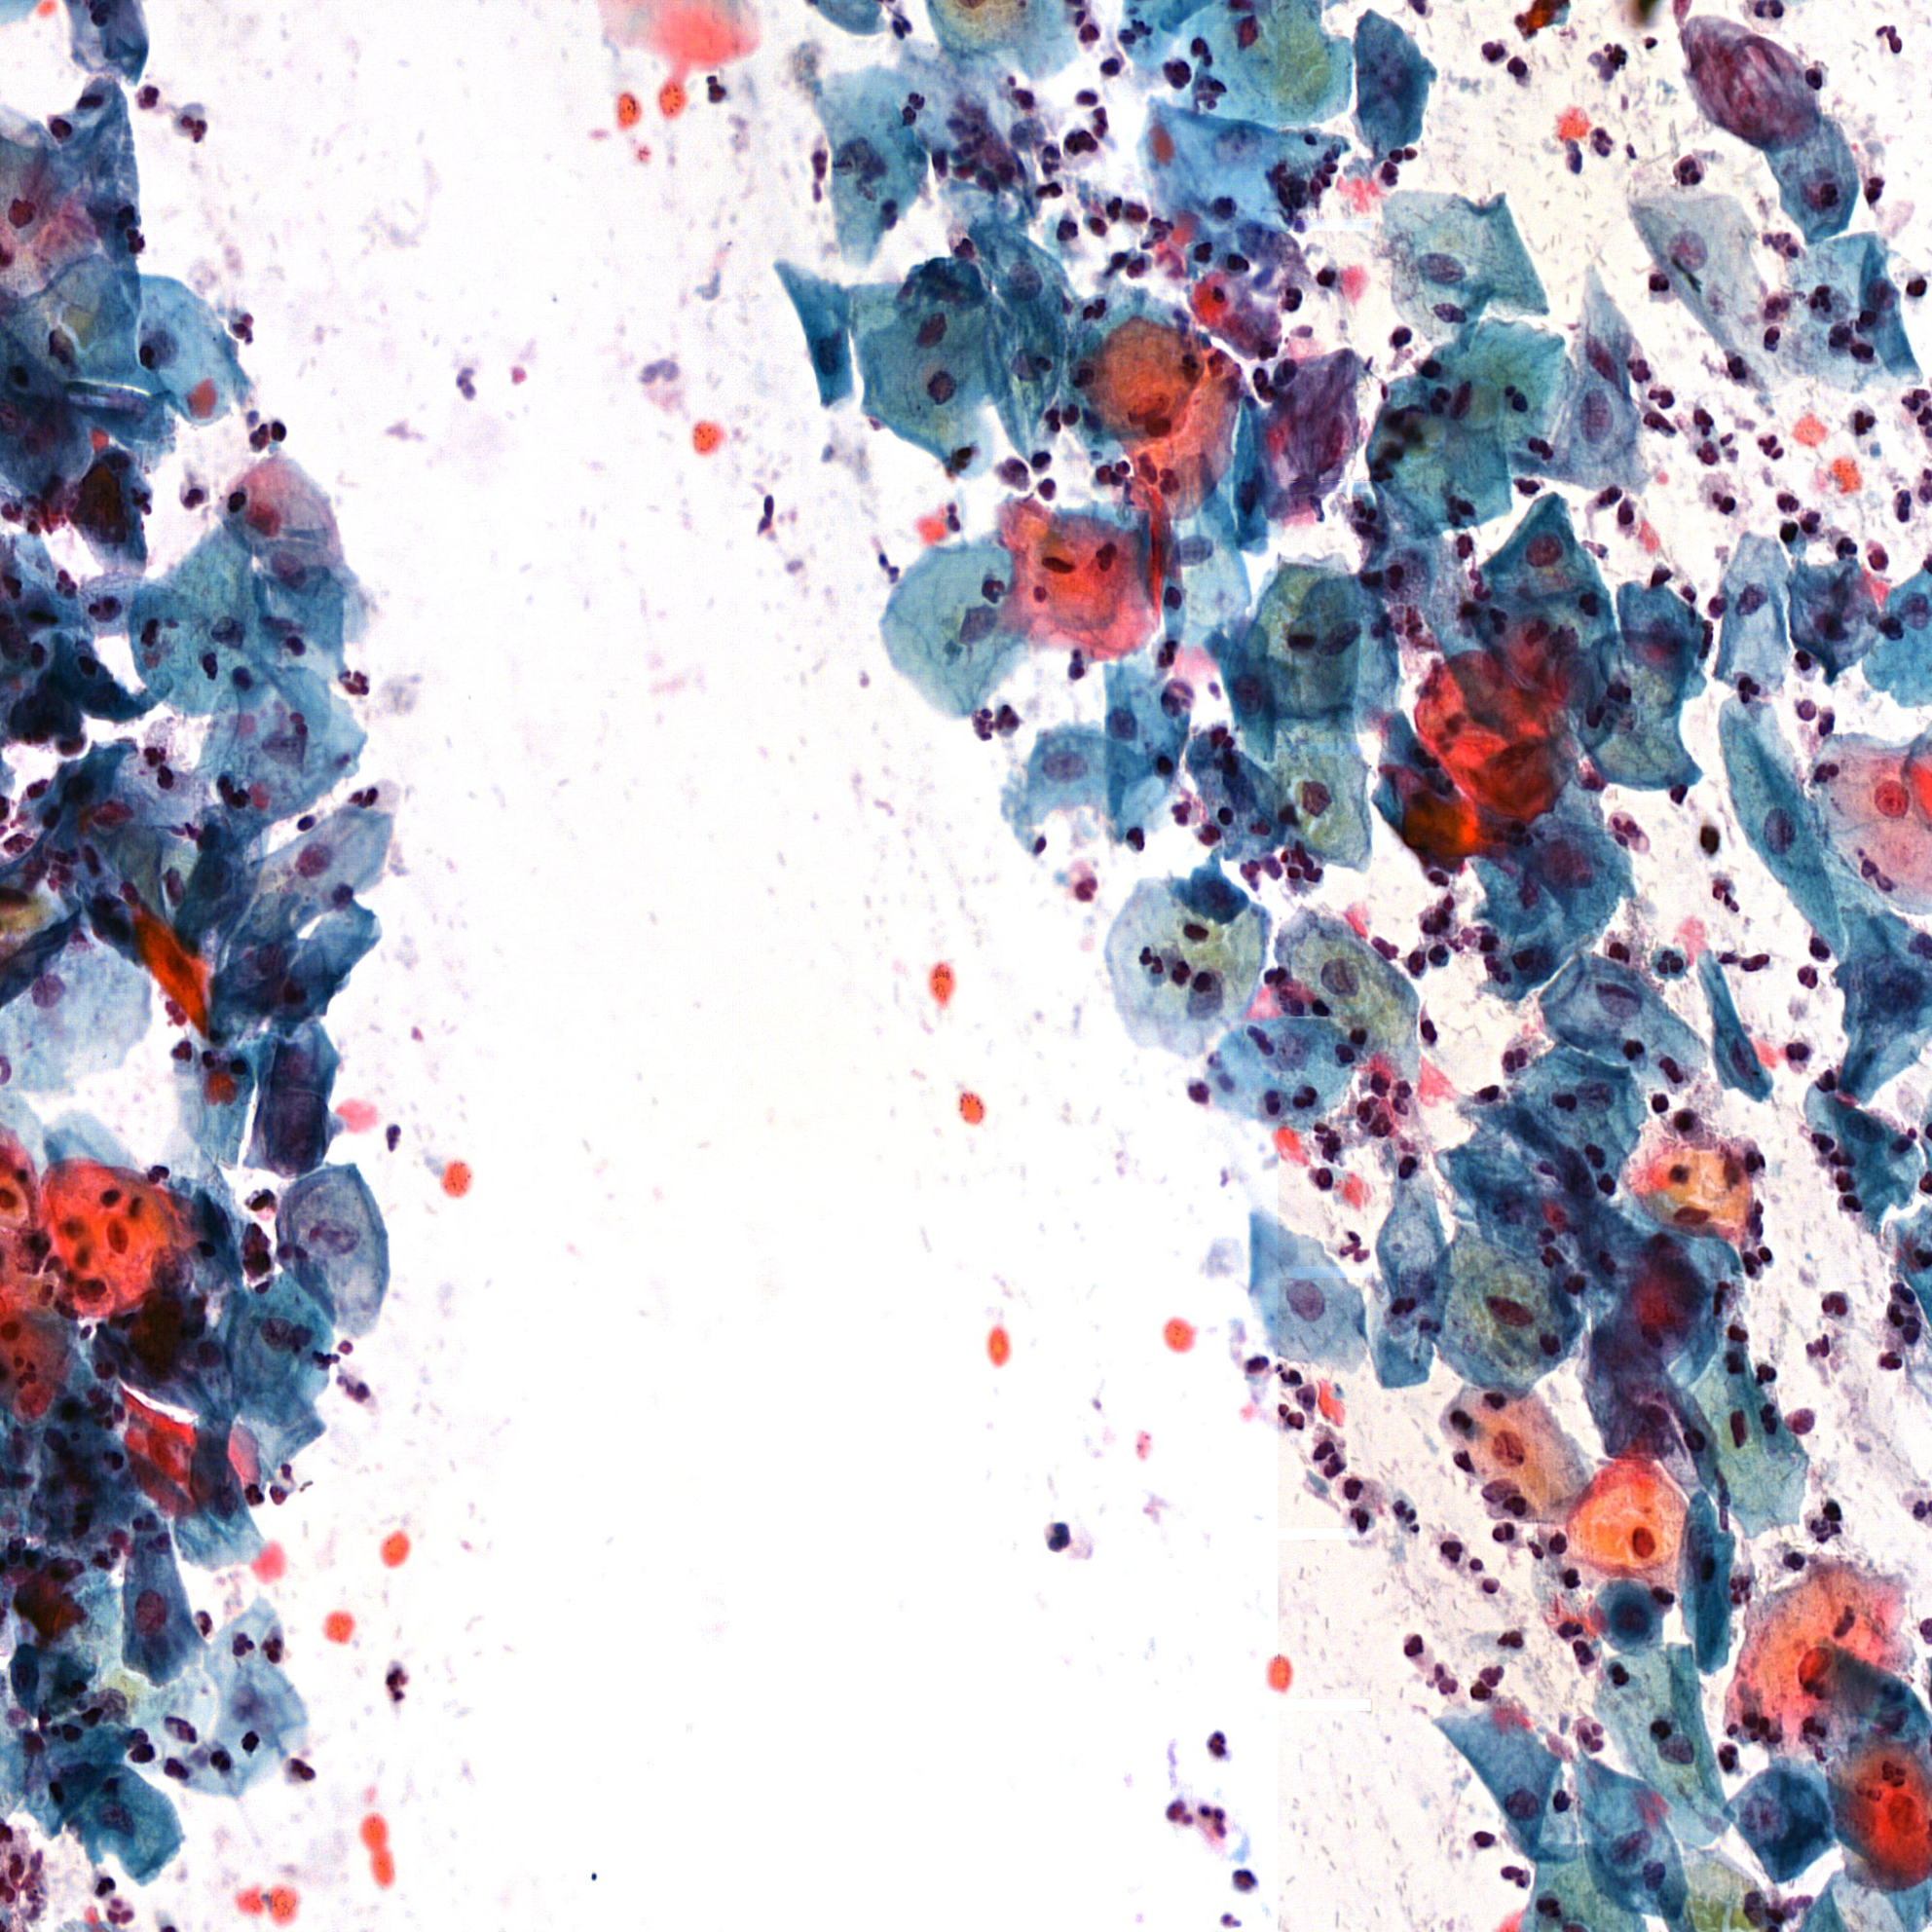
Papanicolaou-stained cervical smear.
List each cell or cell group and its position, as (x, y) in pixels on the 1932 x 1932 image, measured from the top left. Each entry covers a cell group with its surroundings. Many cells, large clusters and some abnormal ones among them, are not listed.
- (1692, 261): normal cells (NILM)
- (1022, 610): normal cells (NILM)
- (253, 644): normal cells (NILM)
- (1594, 651): normal cells (NILM)
- (1303, 713): normal cells (NILM)
- (1101, 762): normal cells (NILM)
- (1802, 900): abnormal epithelial cells
- (1260, 997): normal cells (NILM)
- (67, 1015): normal cells (NILM)
- (1317, 1293): normal cells (NILM)
- (252, 1708): normal cells (NILM)
- (106, 1797): abnormal epithelial cells